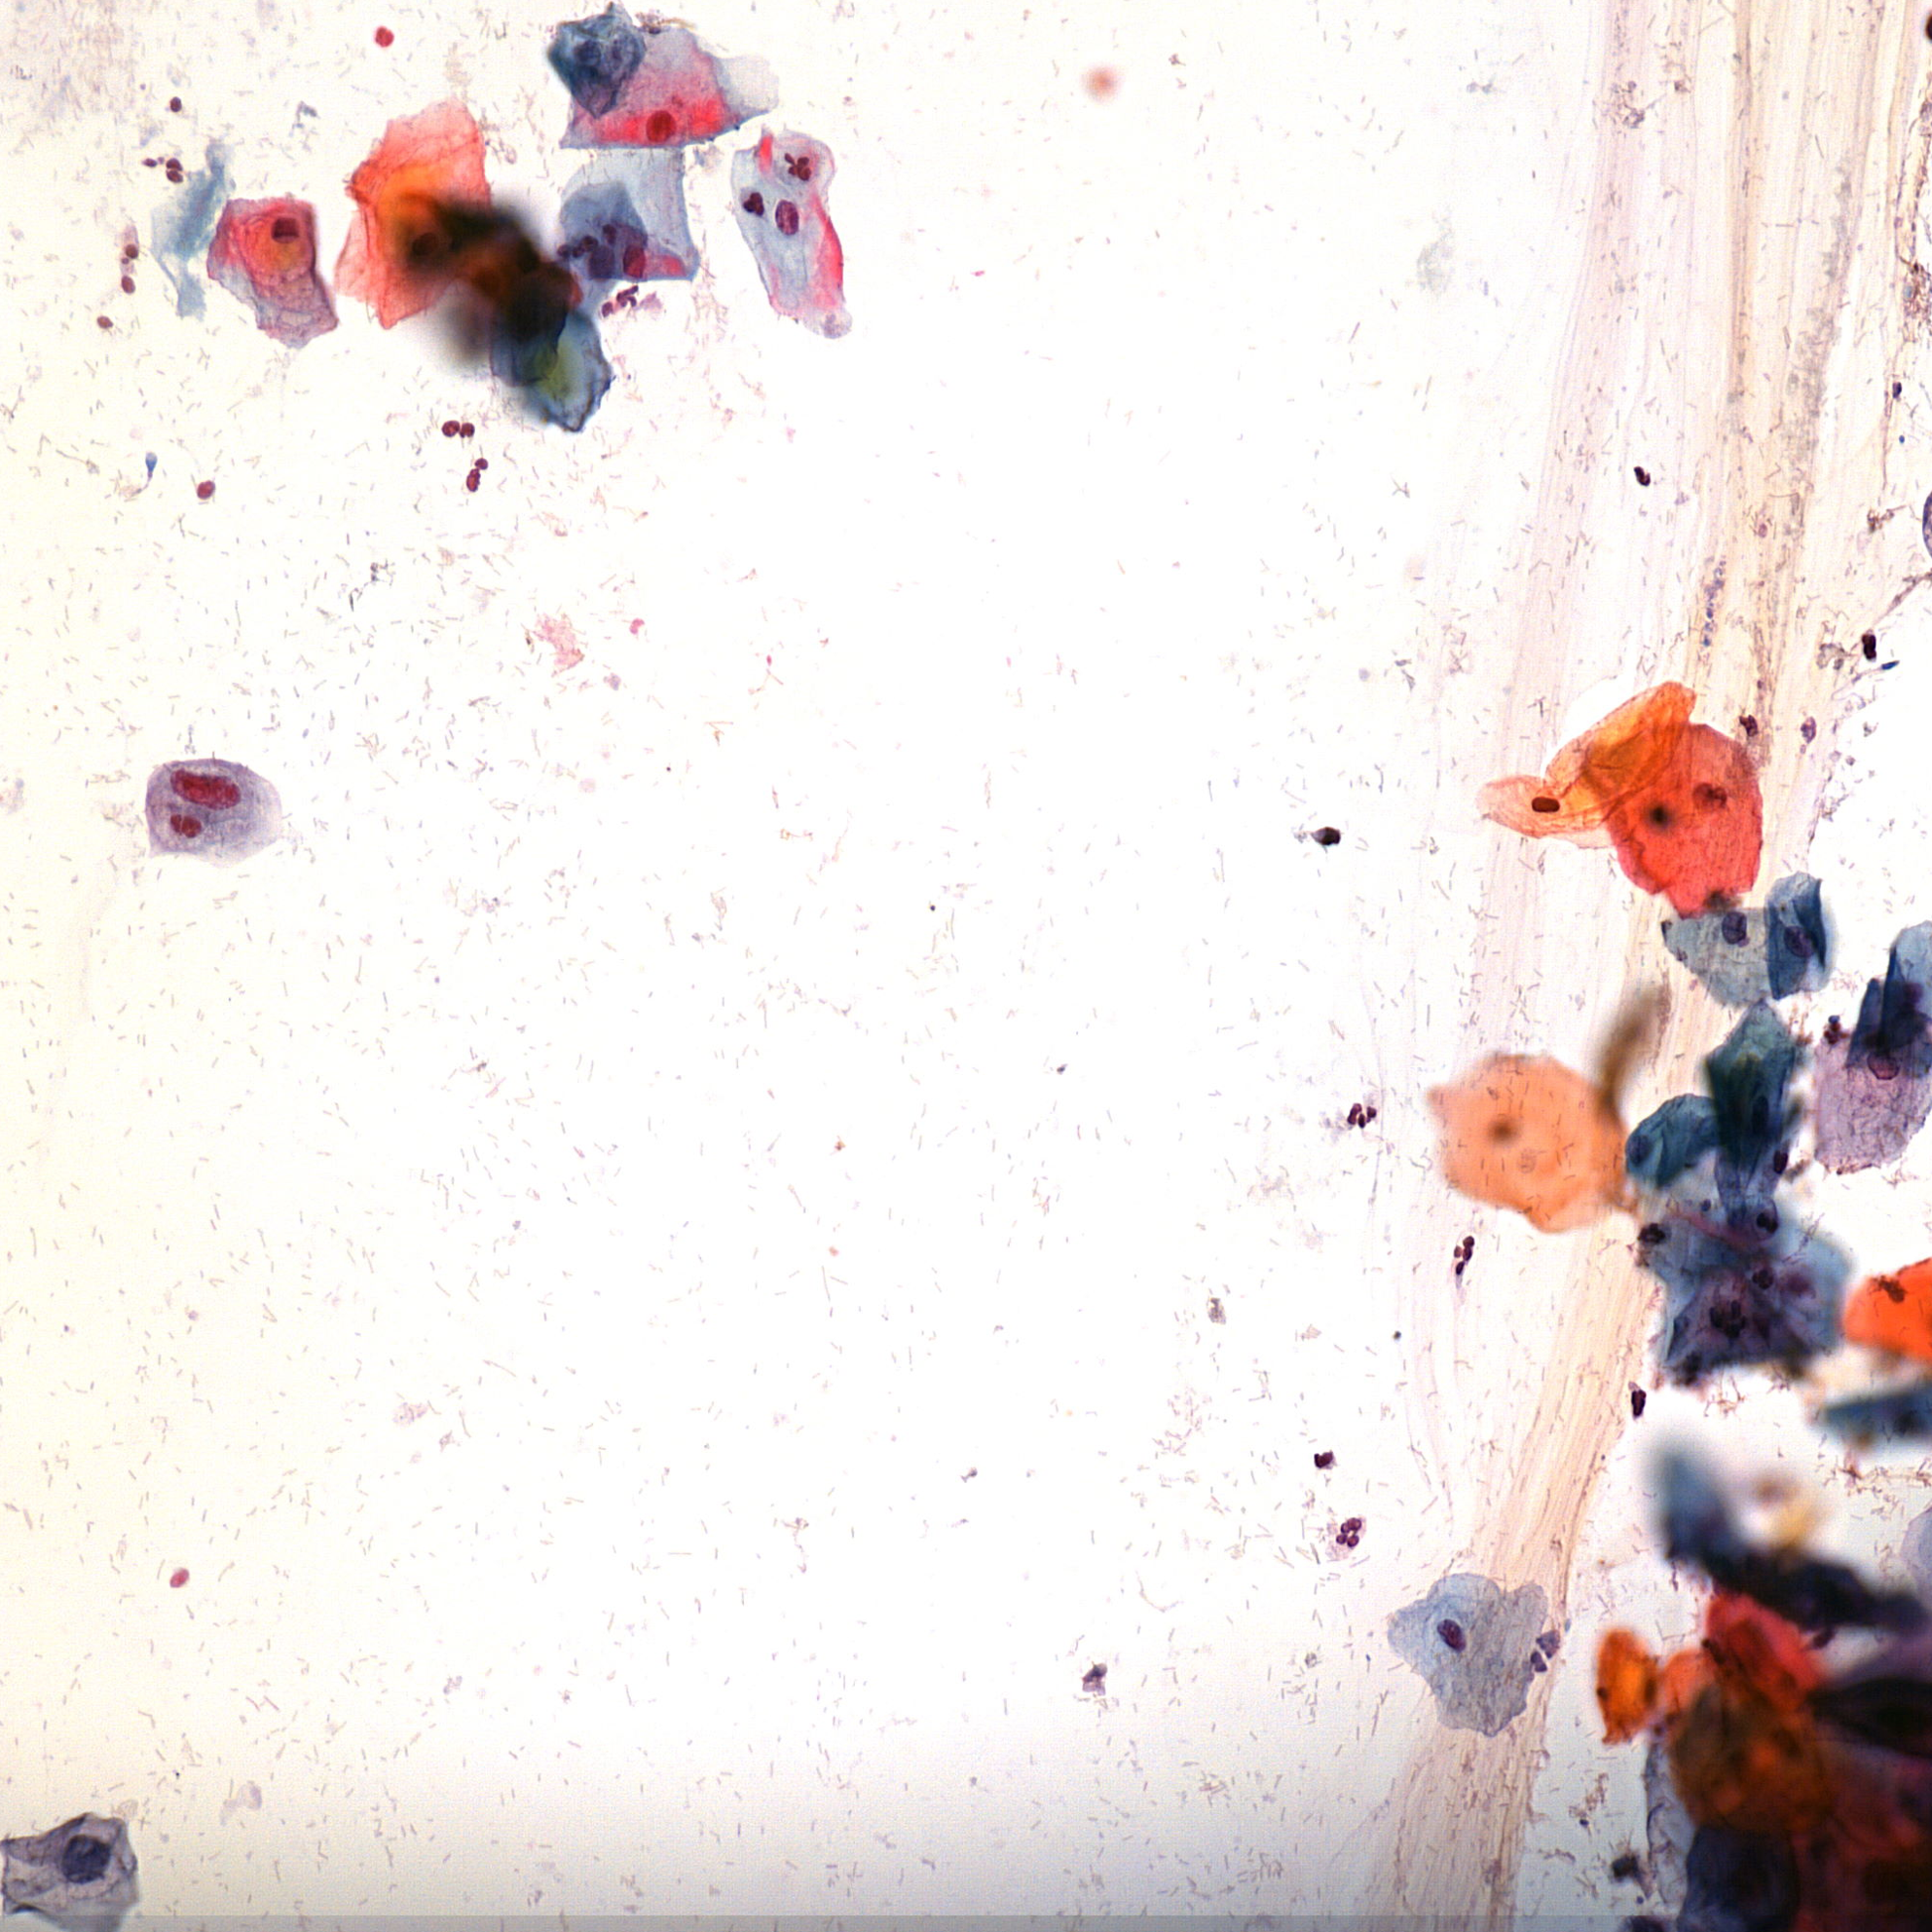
Cervical cytology (conventional smear), Papanicolaou stain.
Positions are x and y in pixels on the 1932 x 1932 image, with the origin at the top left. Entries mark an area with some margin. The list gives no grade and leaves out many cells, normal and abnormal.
1. Normal cells (NILM): x=792, y=228
2. Normal cells (NILM): x=273, y=270
3. Normal cells (NILM): x=1751, y=943
4. Normal cells (NILM): x=1874, y=1049
5. Normal cells (NILM): x=1476, y=1651
6. Abnormal epithelial cells: x=62, y=1879